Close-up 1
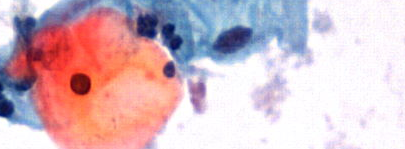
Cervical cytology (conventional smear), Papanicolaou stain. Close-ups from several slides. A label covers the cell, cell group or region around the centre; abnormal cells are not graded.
Screening result: normal cells (NILM)
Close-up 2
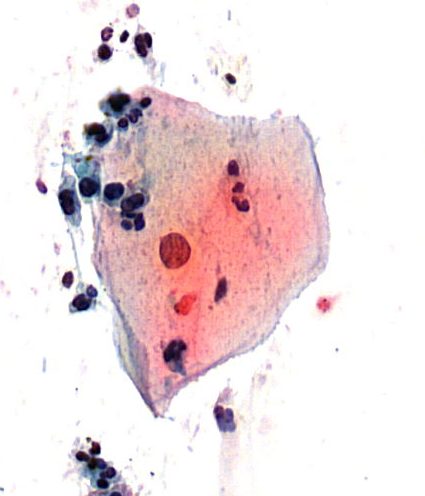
Screening result: normal cells (NILM)